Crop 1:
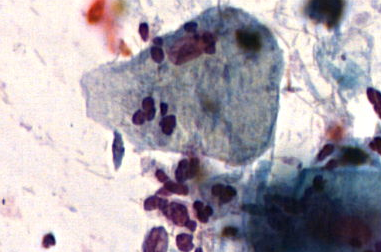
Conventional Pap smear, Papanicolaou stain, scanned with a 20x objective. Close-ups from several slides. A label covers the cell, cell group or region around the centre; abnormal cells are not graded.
Classified as negative for intraepithelial lesion or malignancy (NILM).
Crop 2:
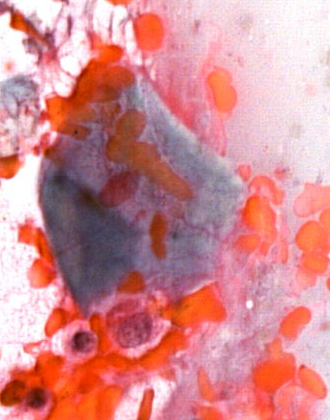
Classified as negative for intraepithelial lesion or malignancy (NILM).